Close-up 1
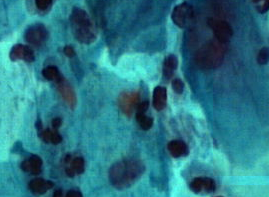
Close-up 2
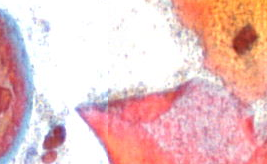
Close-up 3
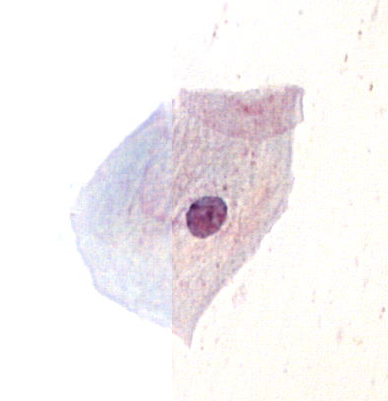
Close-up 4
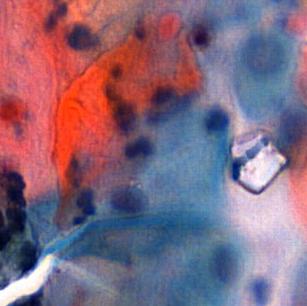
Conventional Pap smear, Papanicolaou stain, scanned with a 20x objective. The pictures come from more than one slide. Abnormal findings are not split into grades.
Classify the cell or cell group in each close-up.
Close-up 1: unsuitable for assessment
Close-up 2: unsuitable for assessment
Close-up 3: negative for intraepithelial lesion or malignancy (NILM)
Close-up 4: unsuitable for assessment